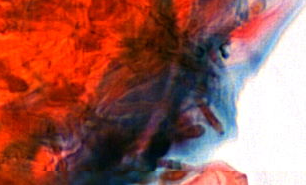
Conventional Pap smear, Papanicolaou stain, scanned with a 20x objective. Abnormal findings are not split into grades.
Interpretation: not interpretable.